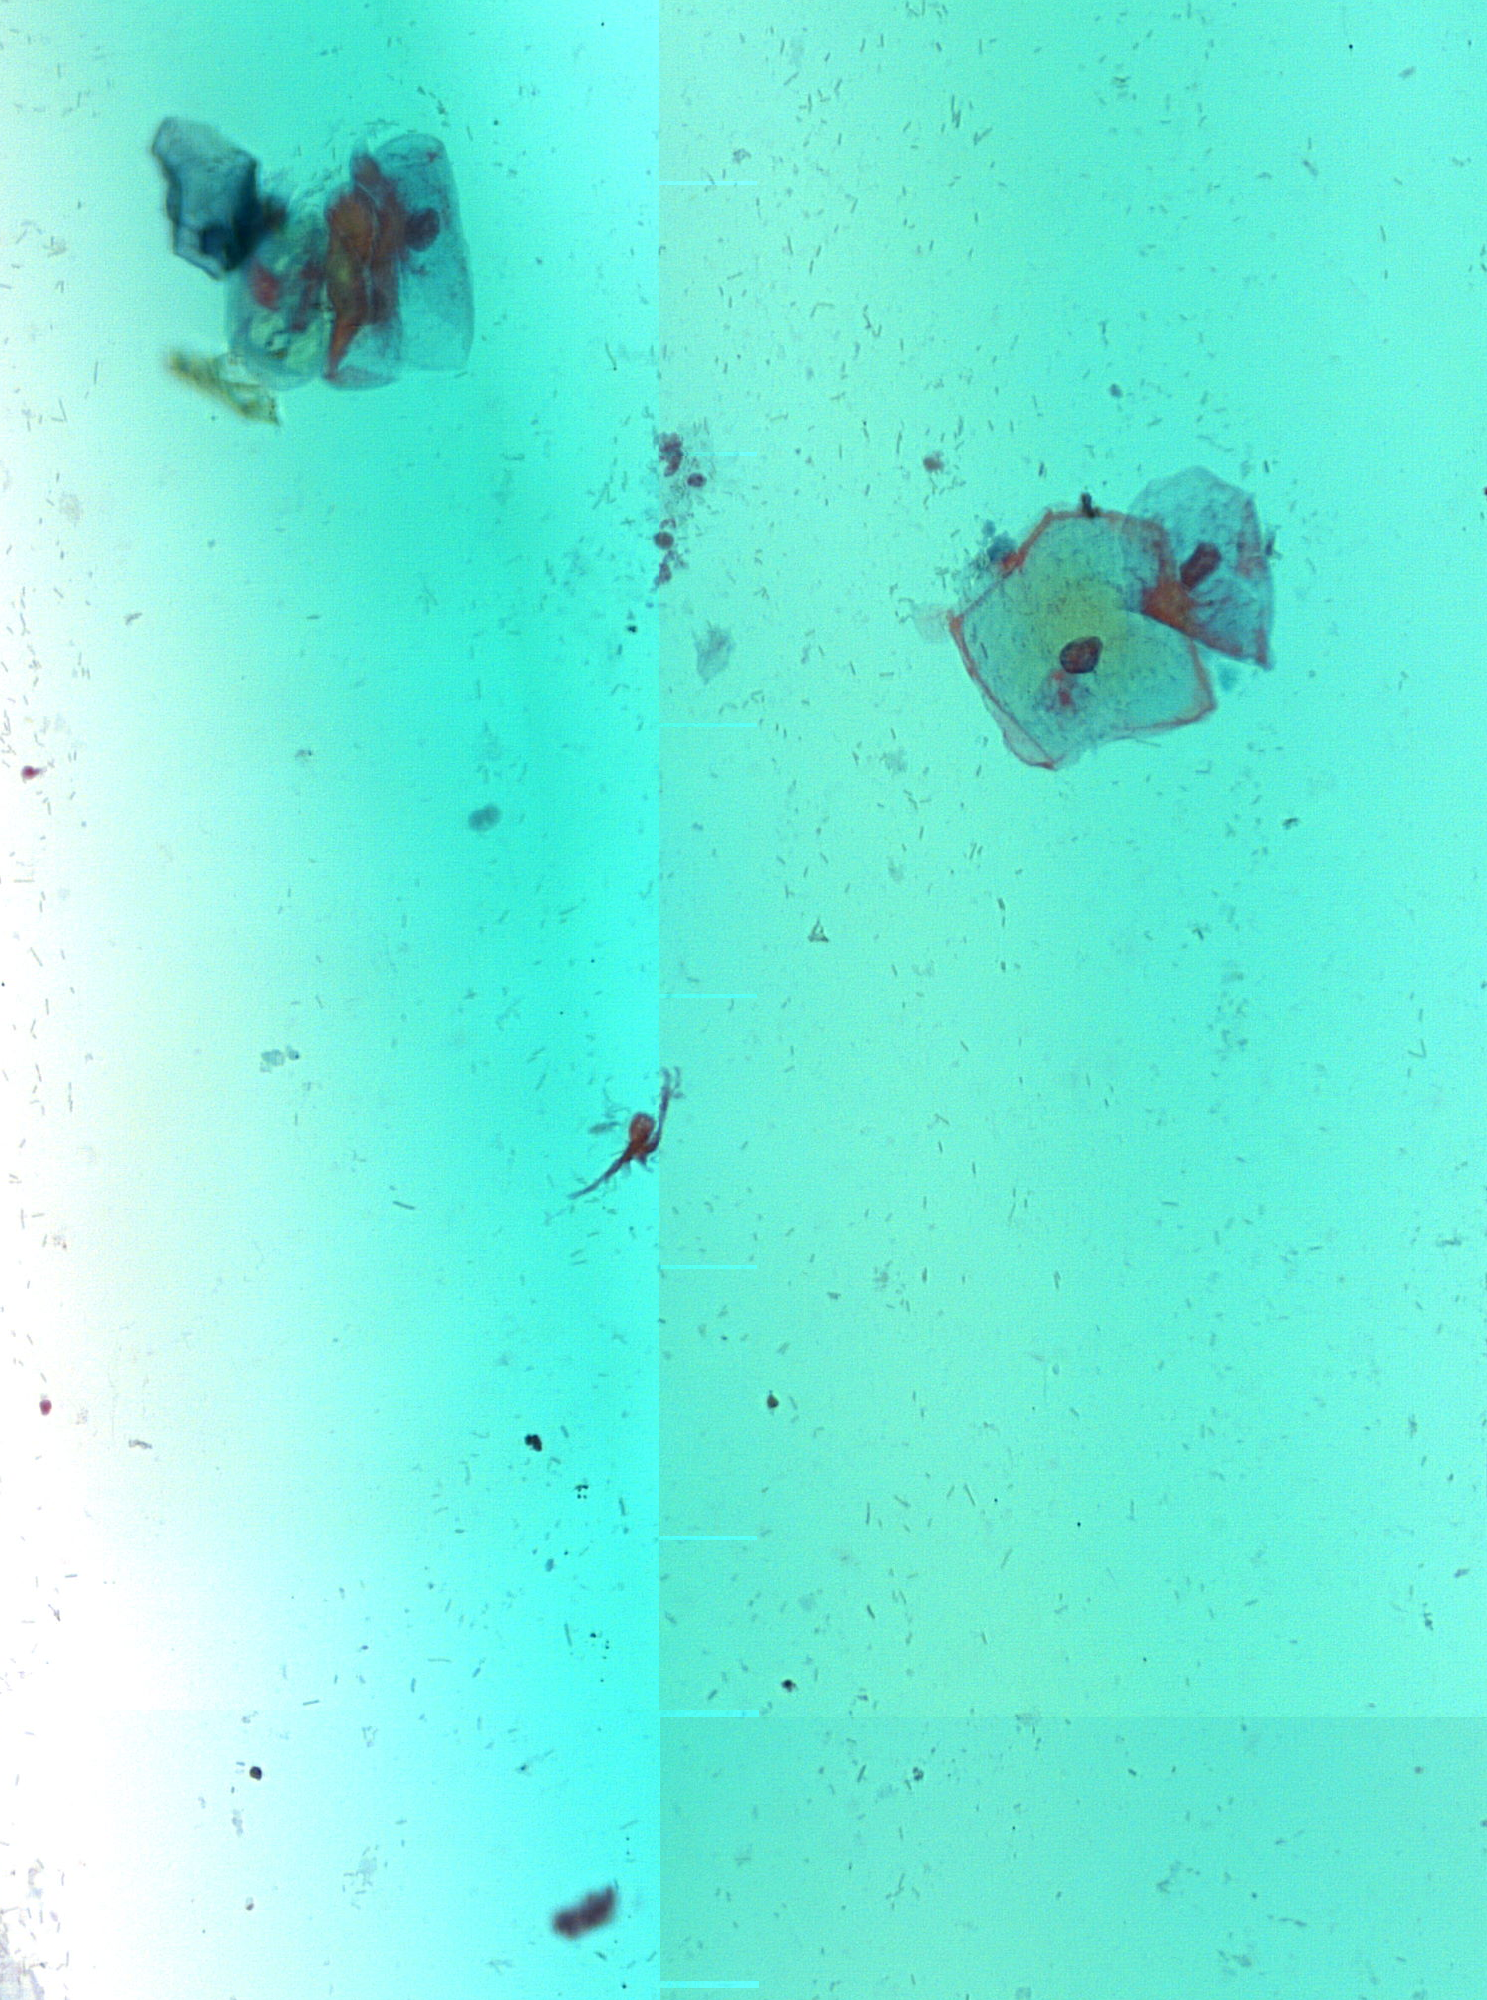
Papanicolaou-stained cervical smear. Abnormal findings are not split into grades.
Screening result: not interpretable